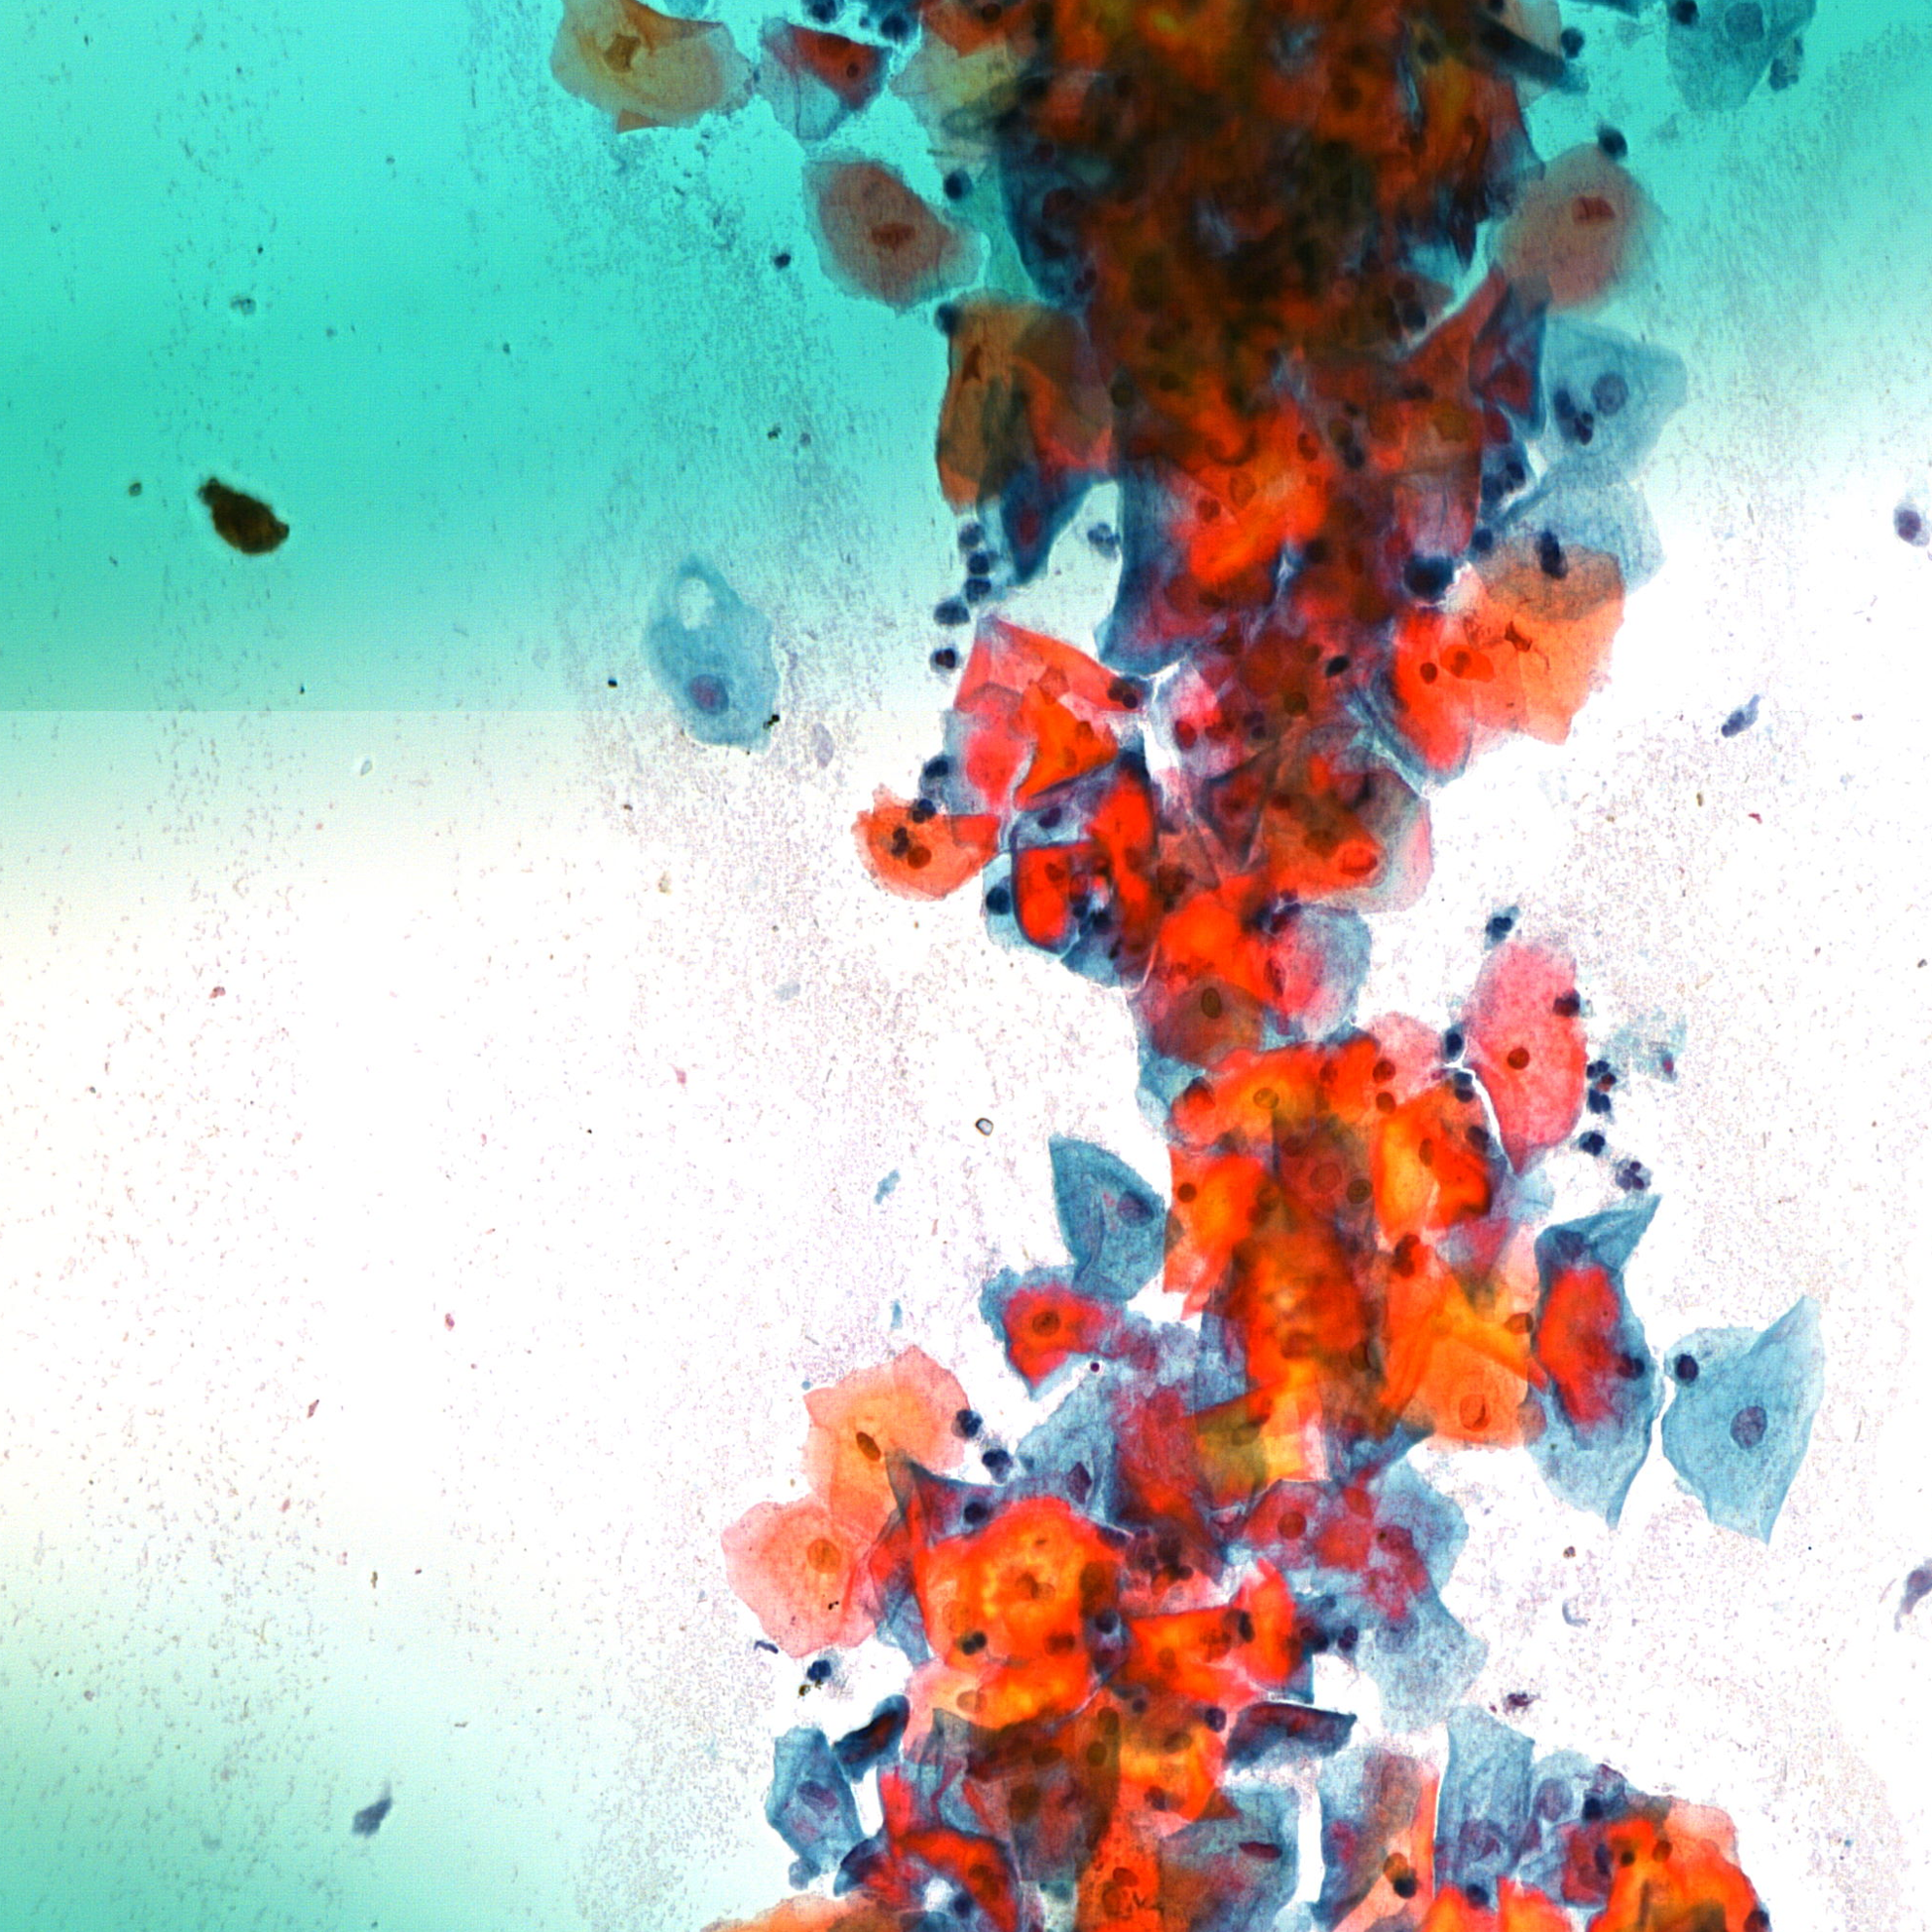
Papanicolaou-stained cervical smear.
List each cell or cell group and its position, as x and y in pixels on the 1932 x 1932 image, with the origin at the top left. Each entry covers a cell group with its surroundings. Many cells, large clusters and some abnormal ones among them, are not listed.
No epithelial abnormality (NILM): x=1705, y=204; x=716, y=669; x=1536, y=1024; x=1114, y=1229; x=1740, y=1425